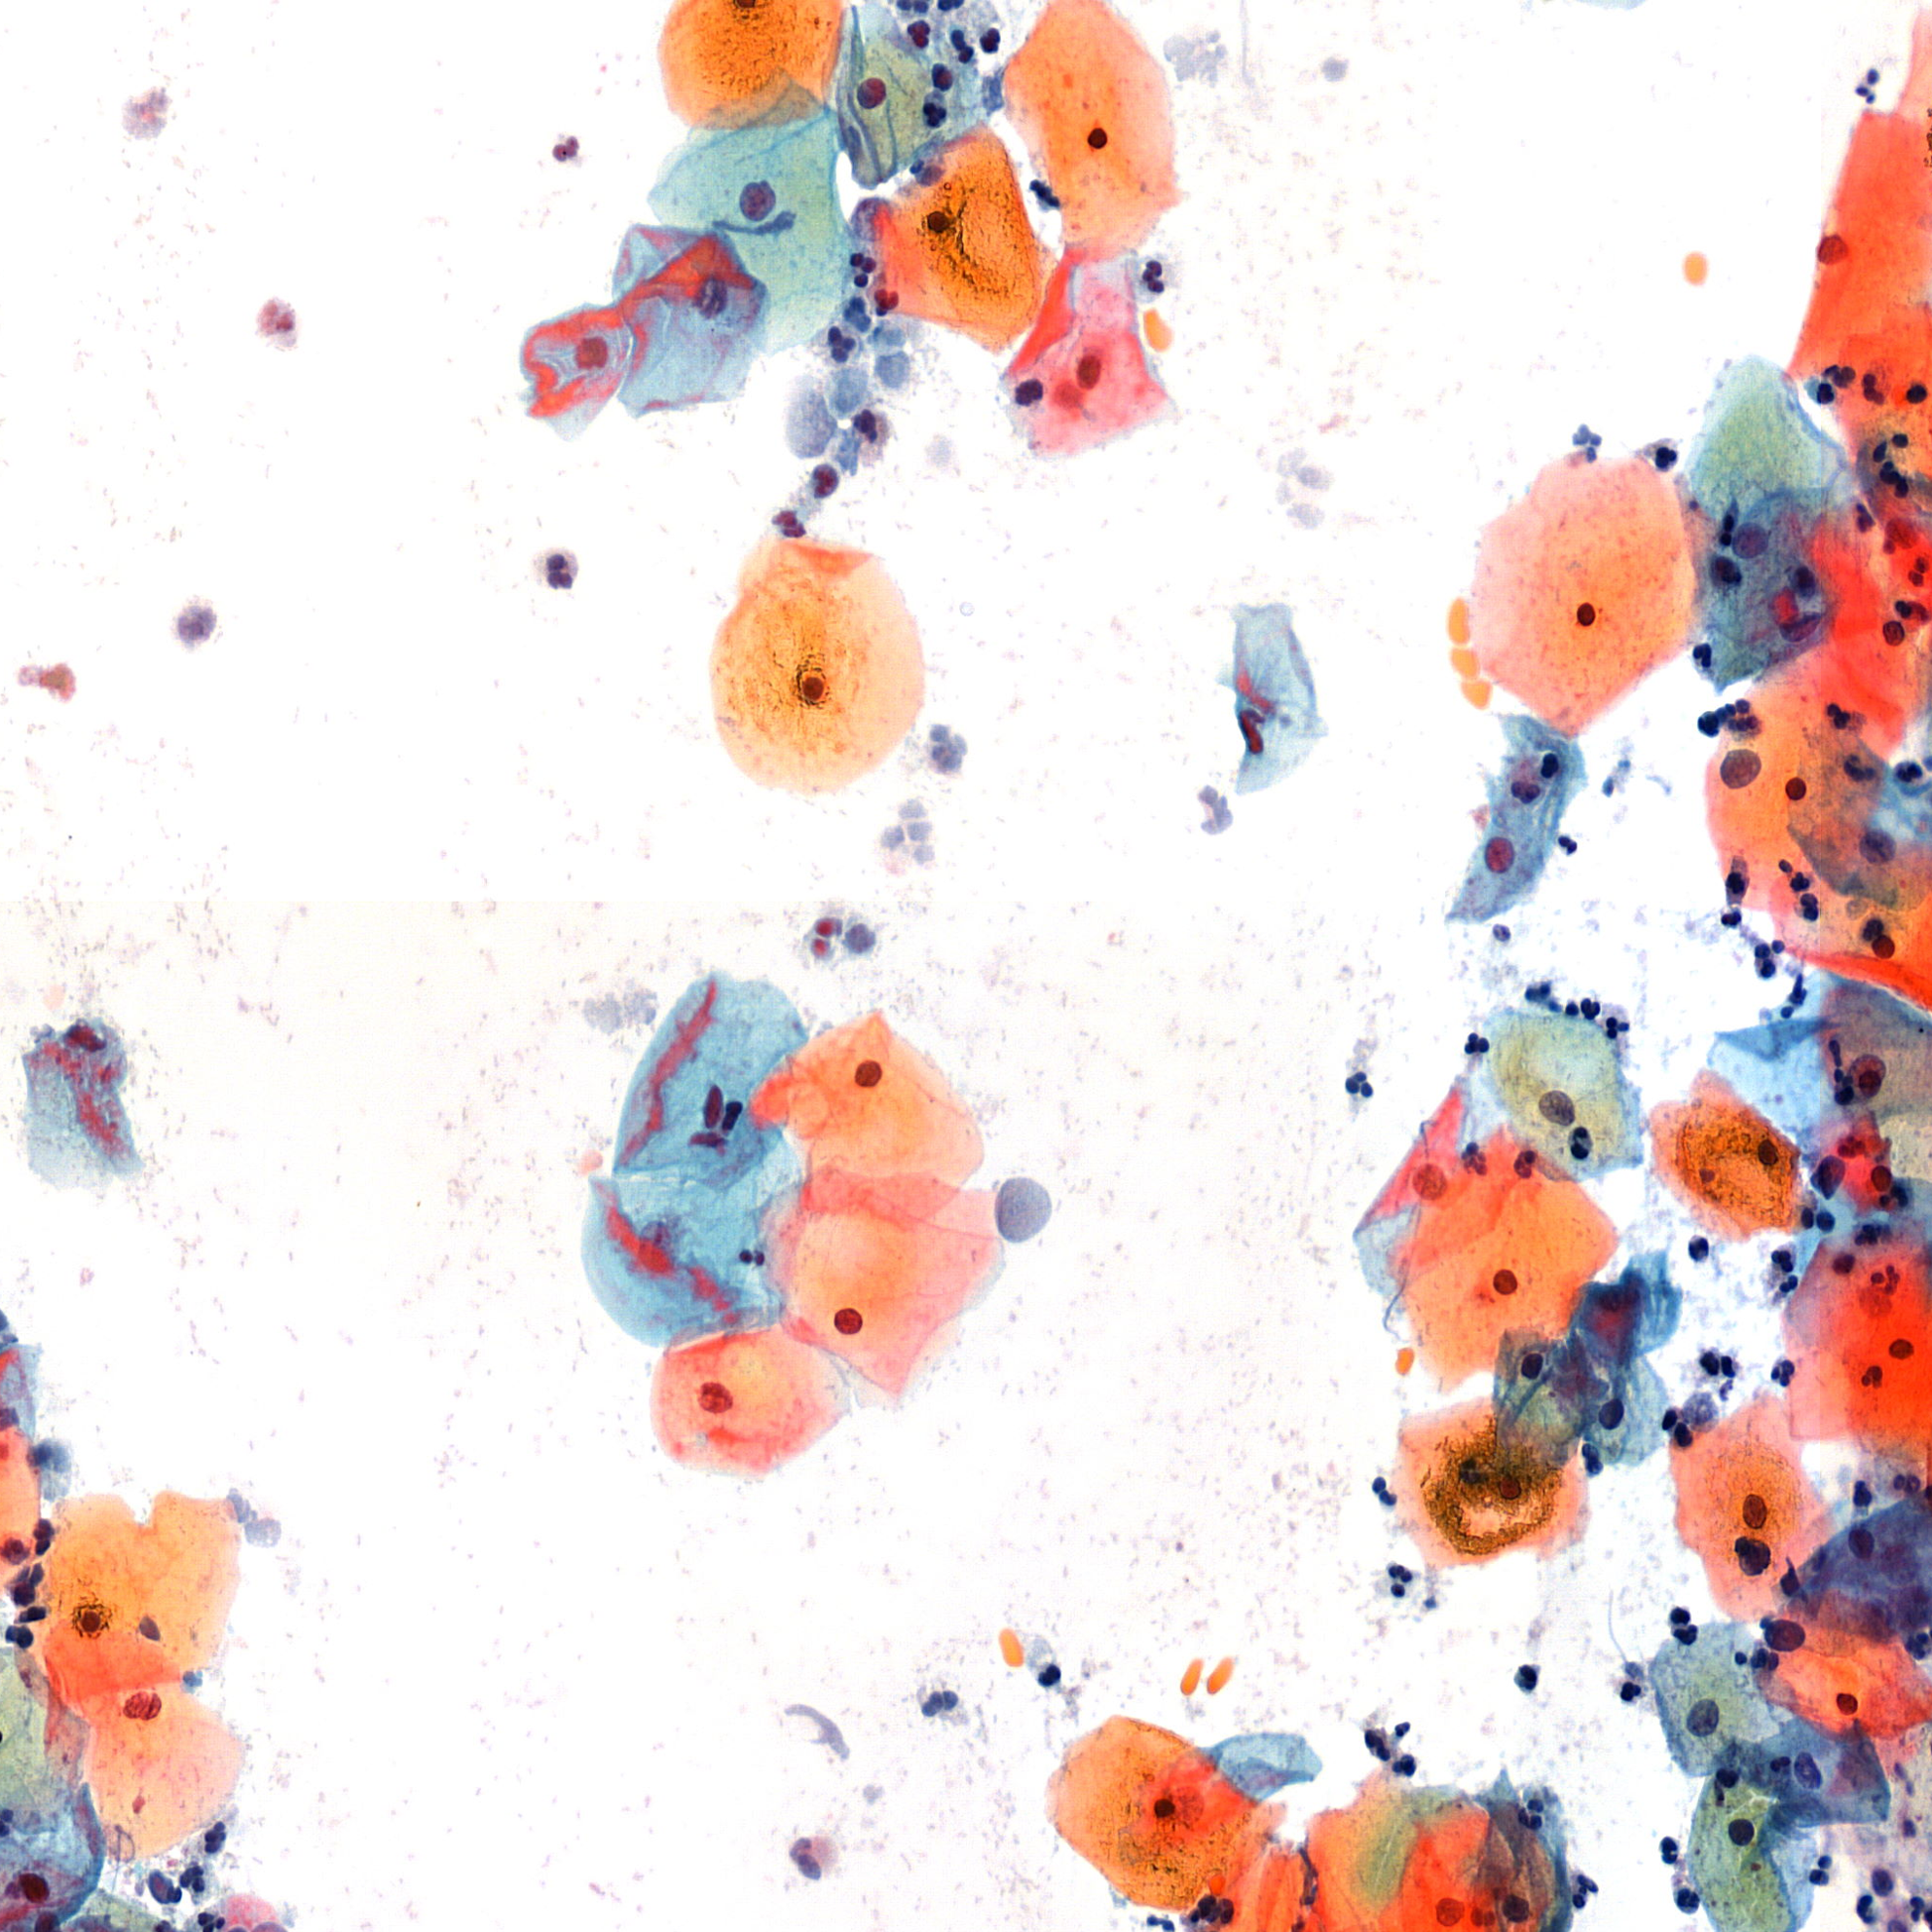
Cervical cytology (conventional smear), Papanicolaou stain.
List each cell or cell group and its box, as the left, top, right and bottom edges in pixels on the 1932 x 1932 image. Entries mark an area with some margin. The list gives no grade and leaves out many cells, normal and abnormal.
1. Normal, NILM: left=1142, top=515, right=1409, bottom=856